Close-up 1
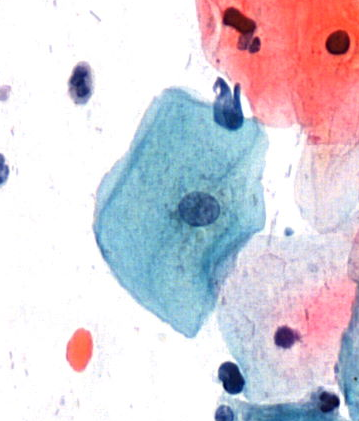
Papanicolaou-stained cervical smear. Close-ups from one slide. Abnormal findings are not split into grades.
Screening result: no epithelial abnormality (NILM)
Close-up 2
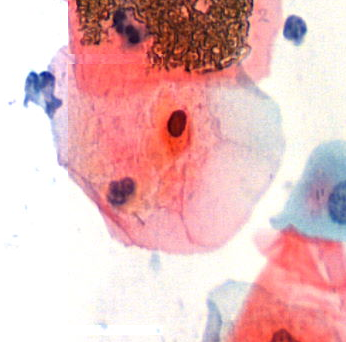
Screening result: no epithelial abnormality (NILM)
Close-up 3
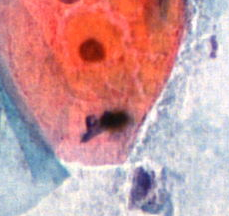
Screening result: no epithelial abnormality (NILM)
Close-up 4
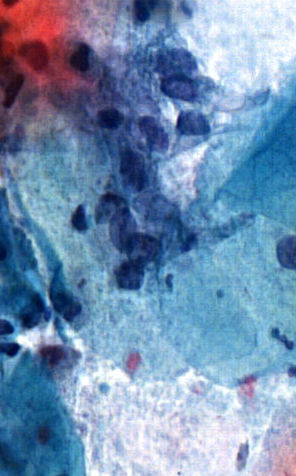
Screening result: not interpretable
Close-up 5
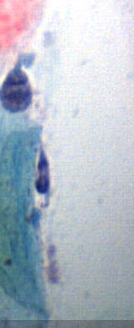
Screening result: not interpretable
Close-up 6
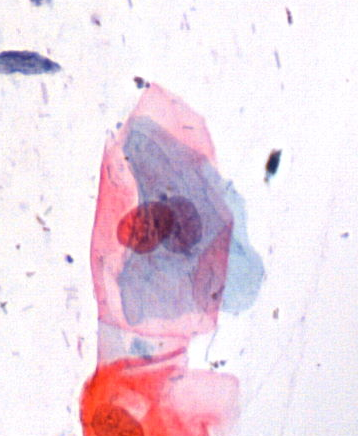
Screening result: abnormal epithelial cells
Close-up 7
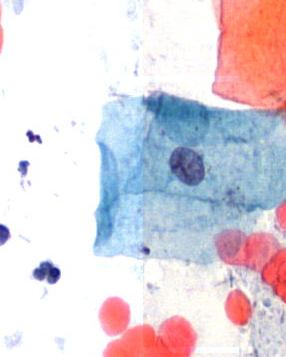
Screening result: no epithelial abnormality (NILM)
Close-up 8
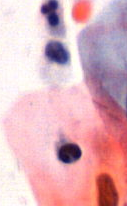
Screening result: no epithelial abnormality (NILM)